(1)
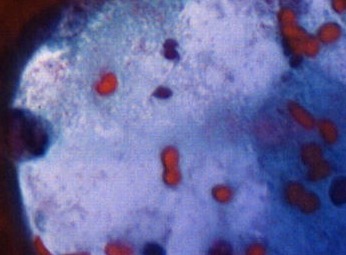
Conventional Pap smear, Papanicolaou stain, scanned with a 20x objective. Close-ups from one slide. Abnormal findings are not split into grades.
Interpretation: unsuitable for assessment.
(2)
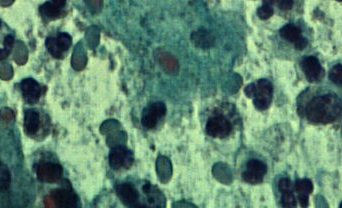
Classified as unsuitable for assessment.